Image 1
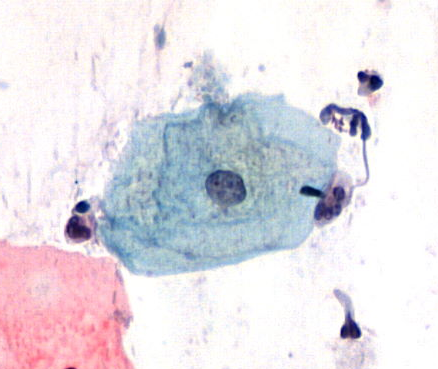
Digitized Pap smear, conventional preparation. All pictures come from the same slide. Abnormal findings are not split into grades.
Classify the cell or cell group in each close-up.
Classified as normal, NILM.
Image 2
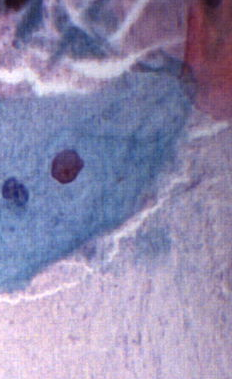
Read as normal, NILM.
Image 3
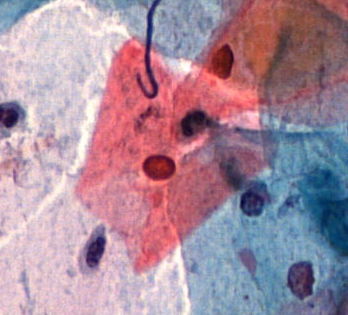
Classified as normal, NILM.
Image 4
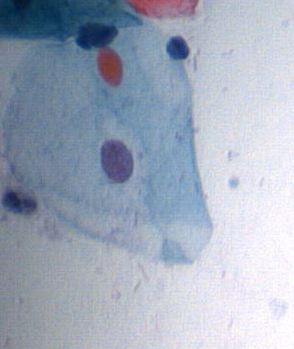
Classified as normal, NILM.